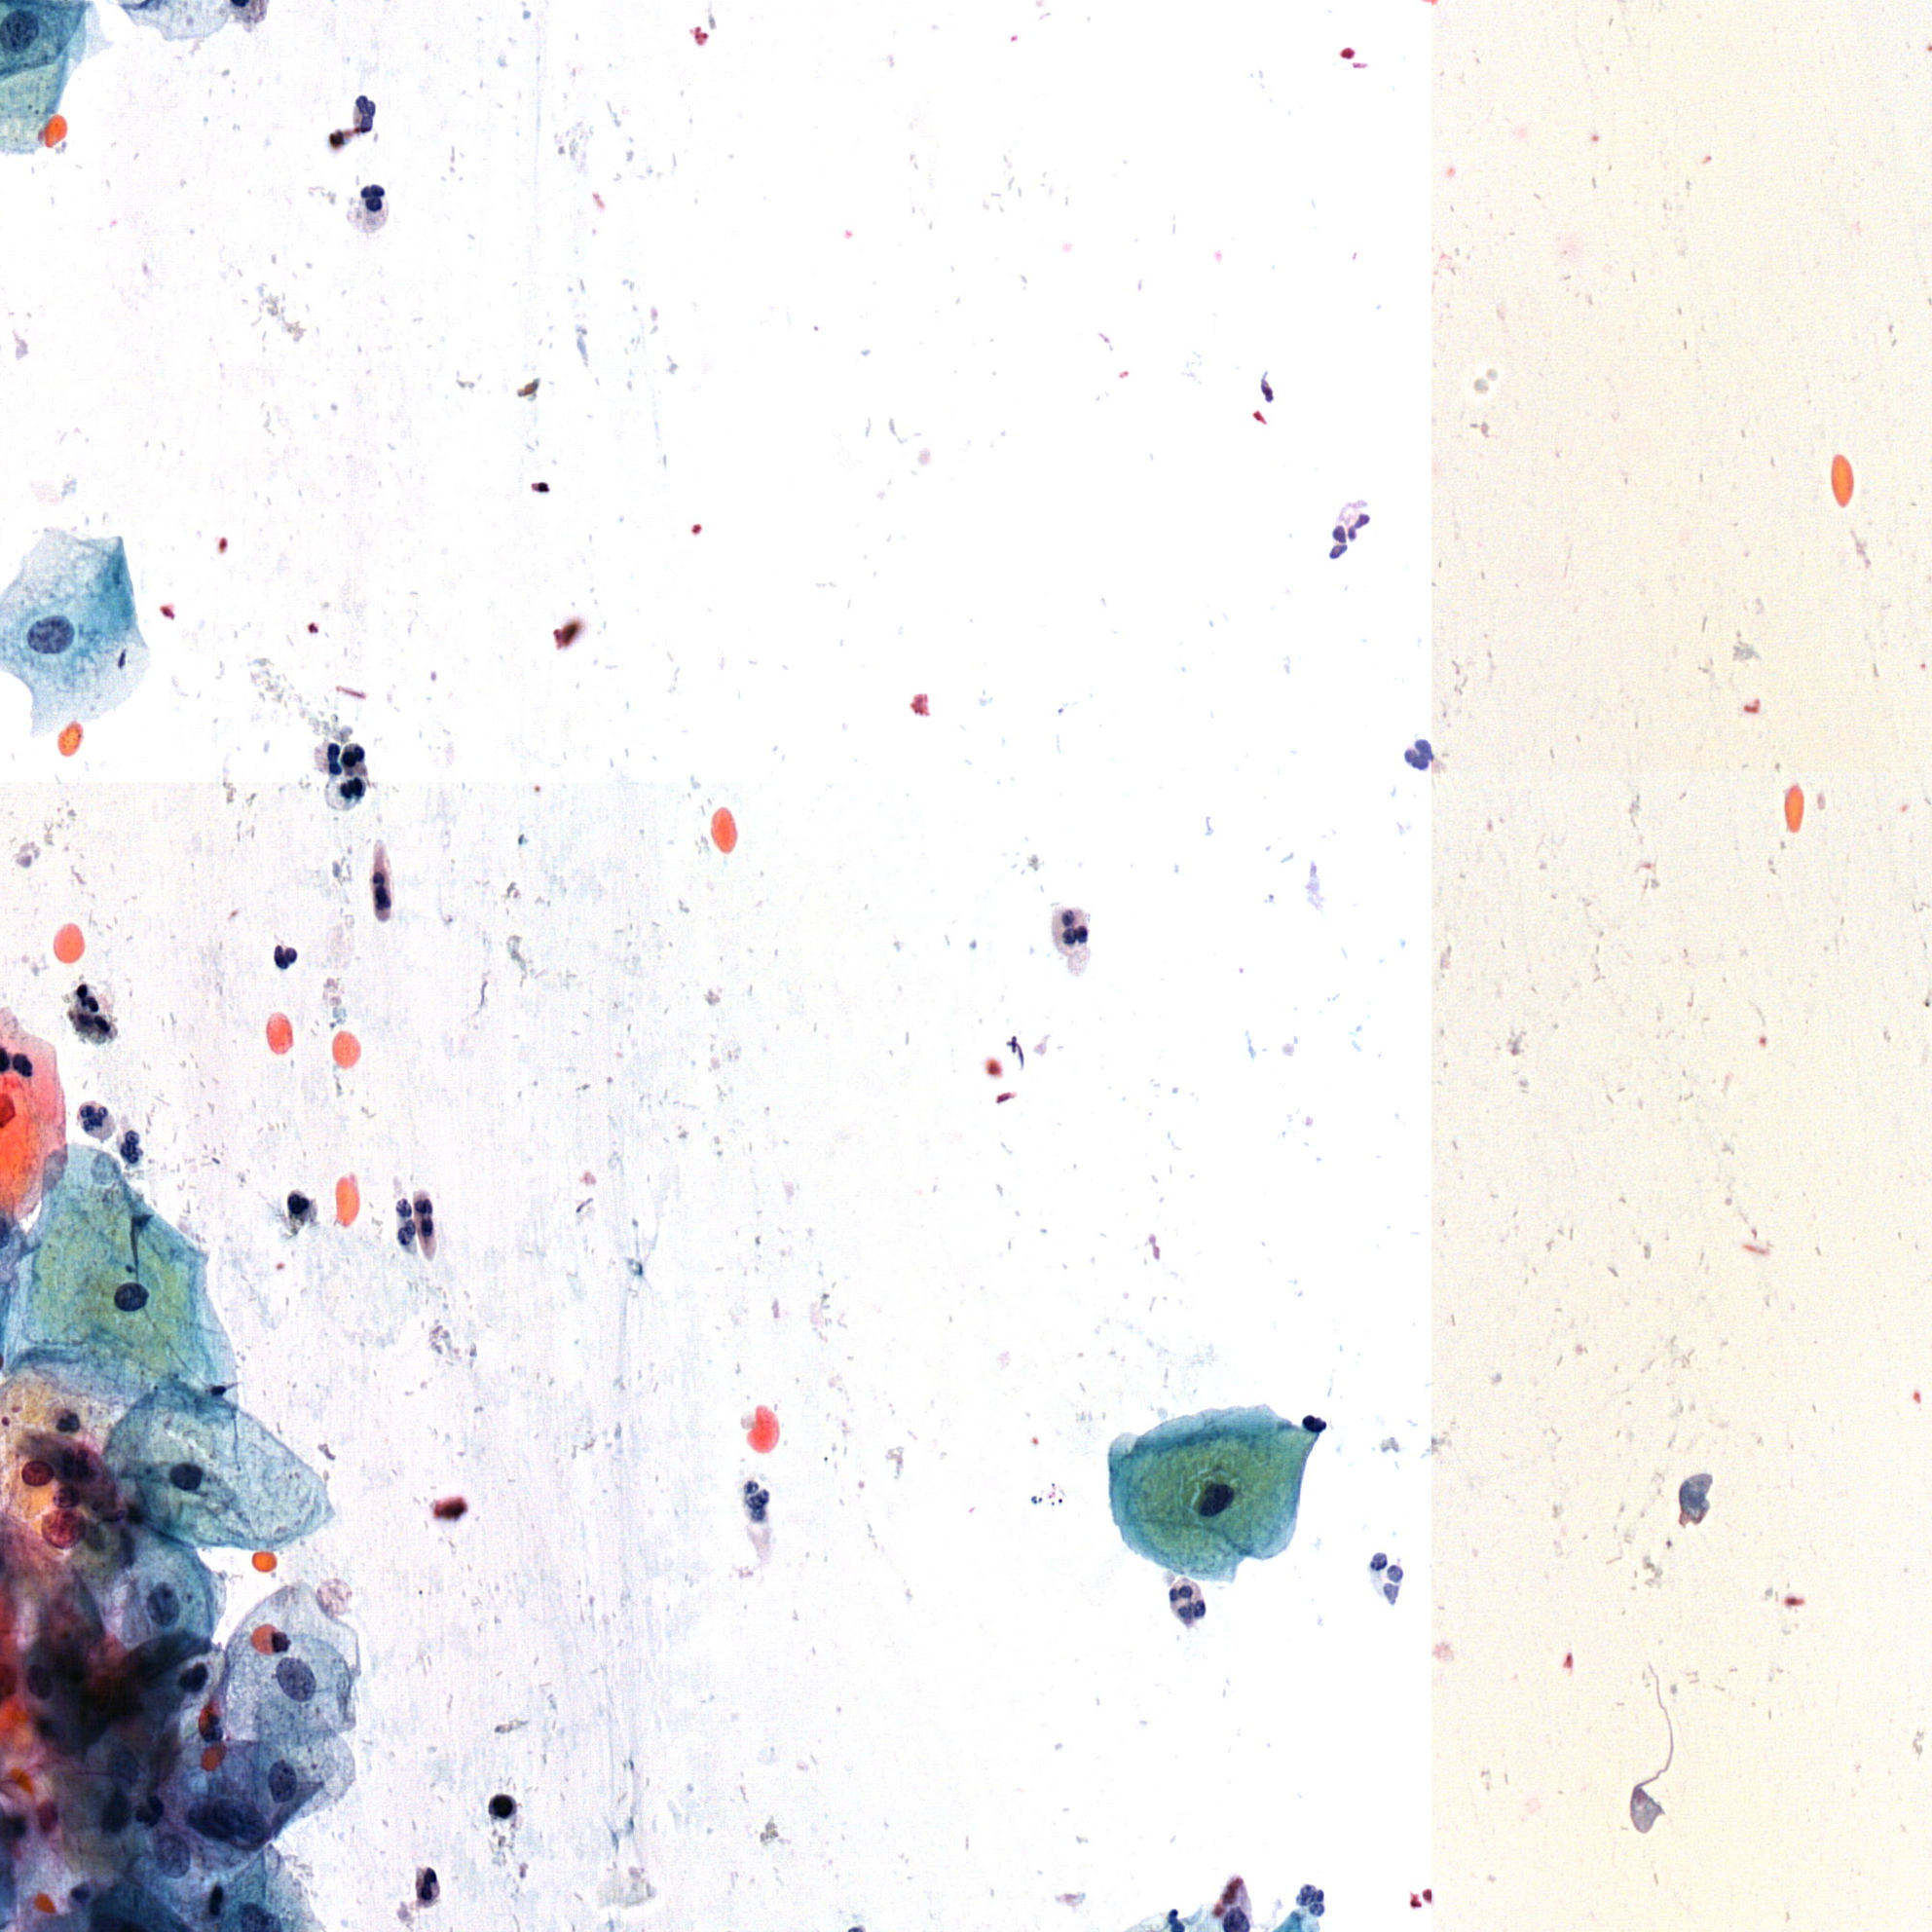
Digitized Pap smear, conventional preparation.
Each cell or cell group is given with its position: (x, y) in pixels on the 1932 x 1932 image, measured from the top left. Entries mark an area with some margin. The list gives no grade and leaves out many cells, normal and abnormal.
Normal cells (NILM): (42, 62); (64, 626); (1201, 1501)